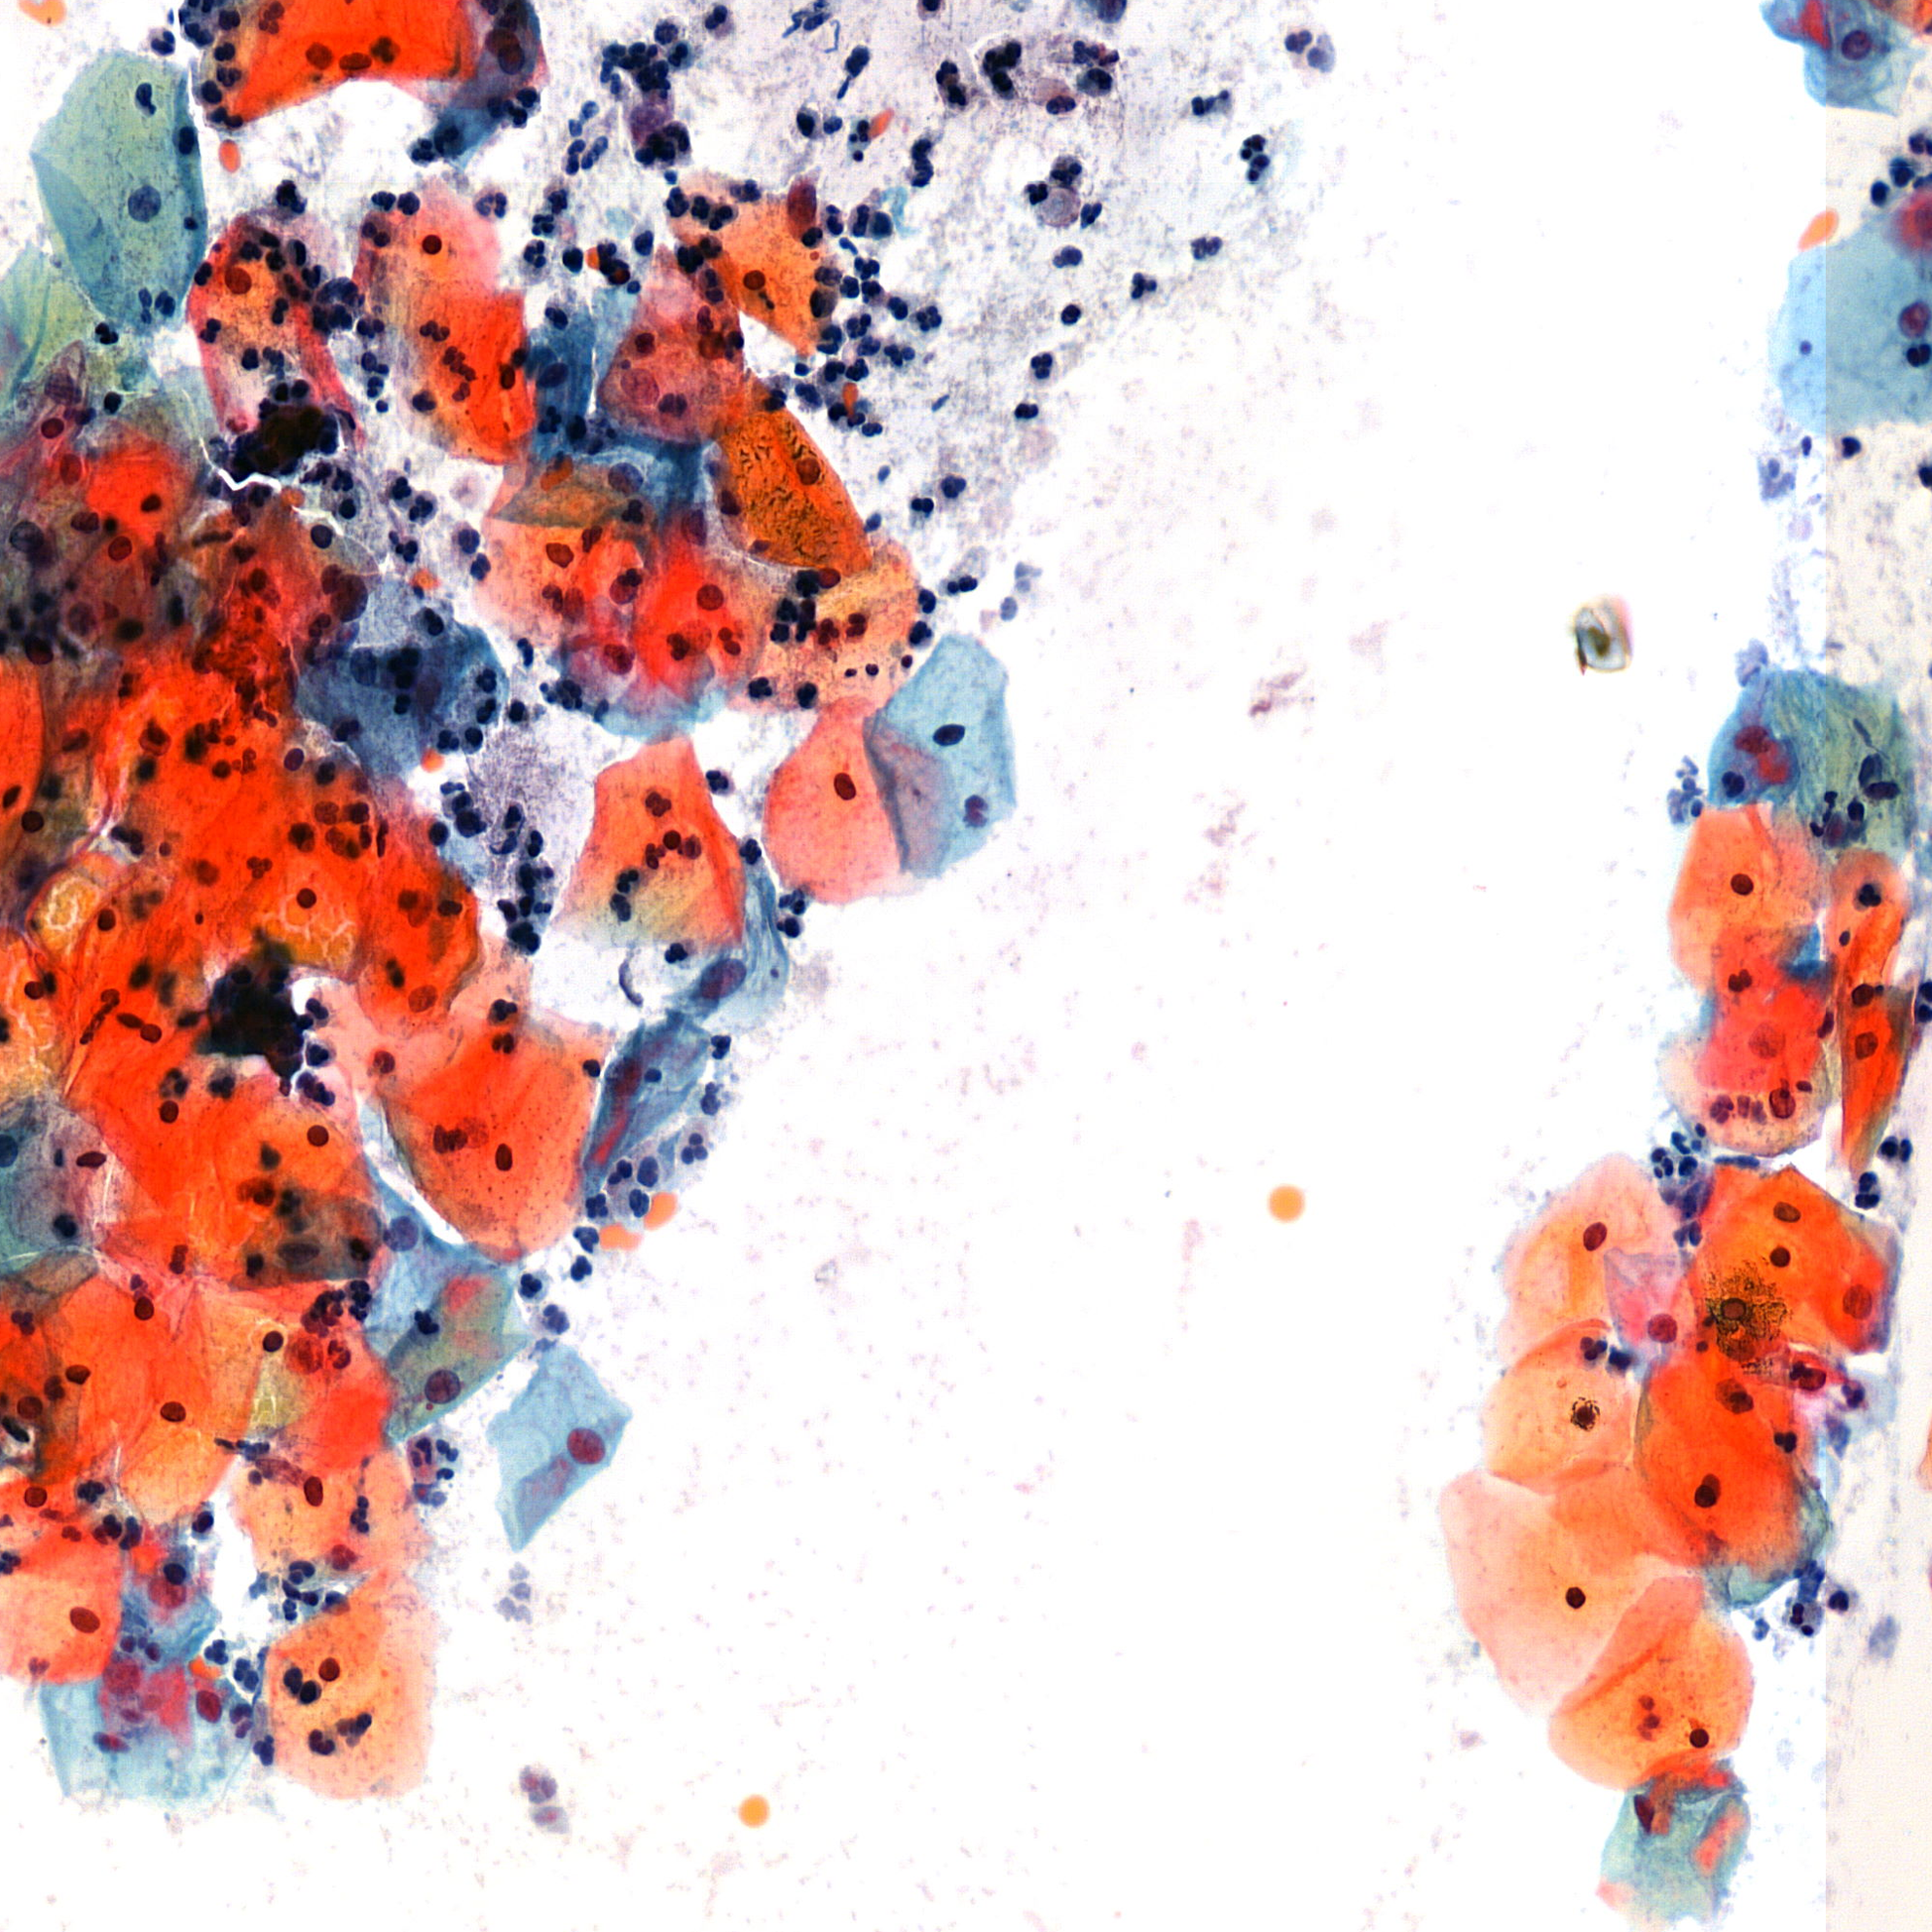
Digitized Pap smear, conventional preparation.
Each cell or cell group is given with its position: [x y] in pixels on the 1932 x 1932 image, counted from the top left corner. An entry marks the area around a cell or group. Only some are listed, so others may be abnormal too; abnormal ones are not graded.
- [1843 48]: normal cells (NILM)
- [135 209]: normal cells (NILM)
- [936 755]: normal cells (NILM)
- [622 1117]: normal cells (NILM)
- [58 1194]: normal cells (NILM)
- [387 1303]: normal cells (NILM)
- [560 1444]: normal cells (NILM)
- [1678 1857]: normal cells (NILM)